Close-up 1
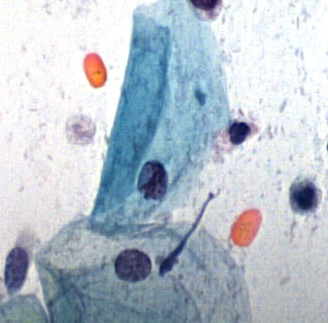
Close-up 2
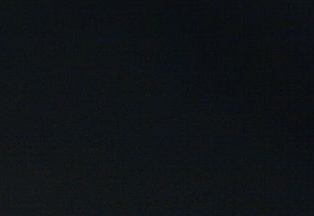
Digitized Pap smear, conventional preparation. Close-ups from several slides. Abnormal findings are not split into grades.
Close-up 1: negative for intraepithelial lesion or malignancy (NILM)
Close-up 2: not interpretable